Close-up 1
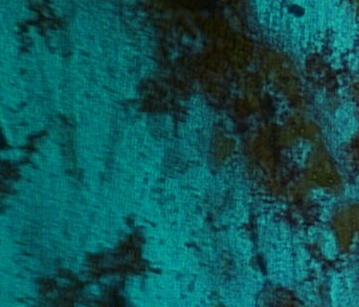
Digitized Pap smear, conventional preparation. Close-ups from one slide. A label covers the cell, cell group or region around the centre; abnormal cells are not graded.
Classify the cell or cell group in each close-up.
Classified as not suitable for evaluation.
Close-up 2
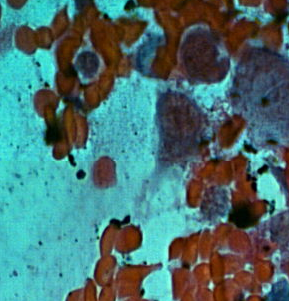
Classified as not suitable for evaluation.
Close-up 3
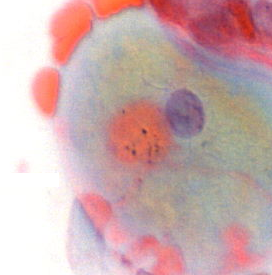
Read as normal cells (NILM).
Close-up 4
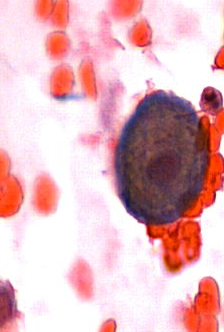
Normal cells (NILM).
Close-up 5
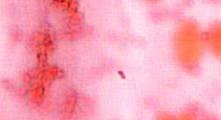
Classified as not suitable for evaluation.
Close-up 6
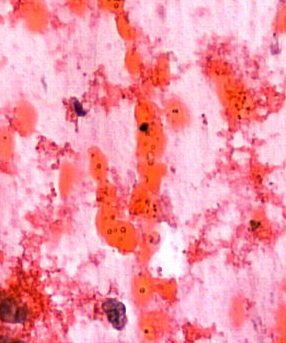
Classified as not suitable for evaluation.
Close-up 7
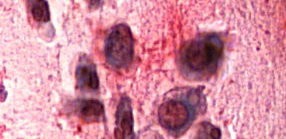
Classified as not suitable for evaluation.
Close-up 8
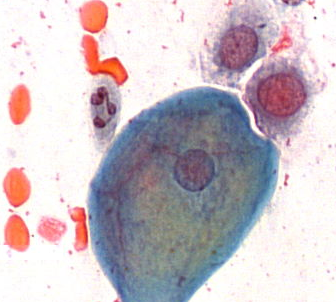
Read as normal cells (NILM).